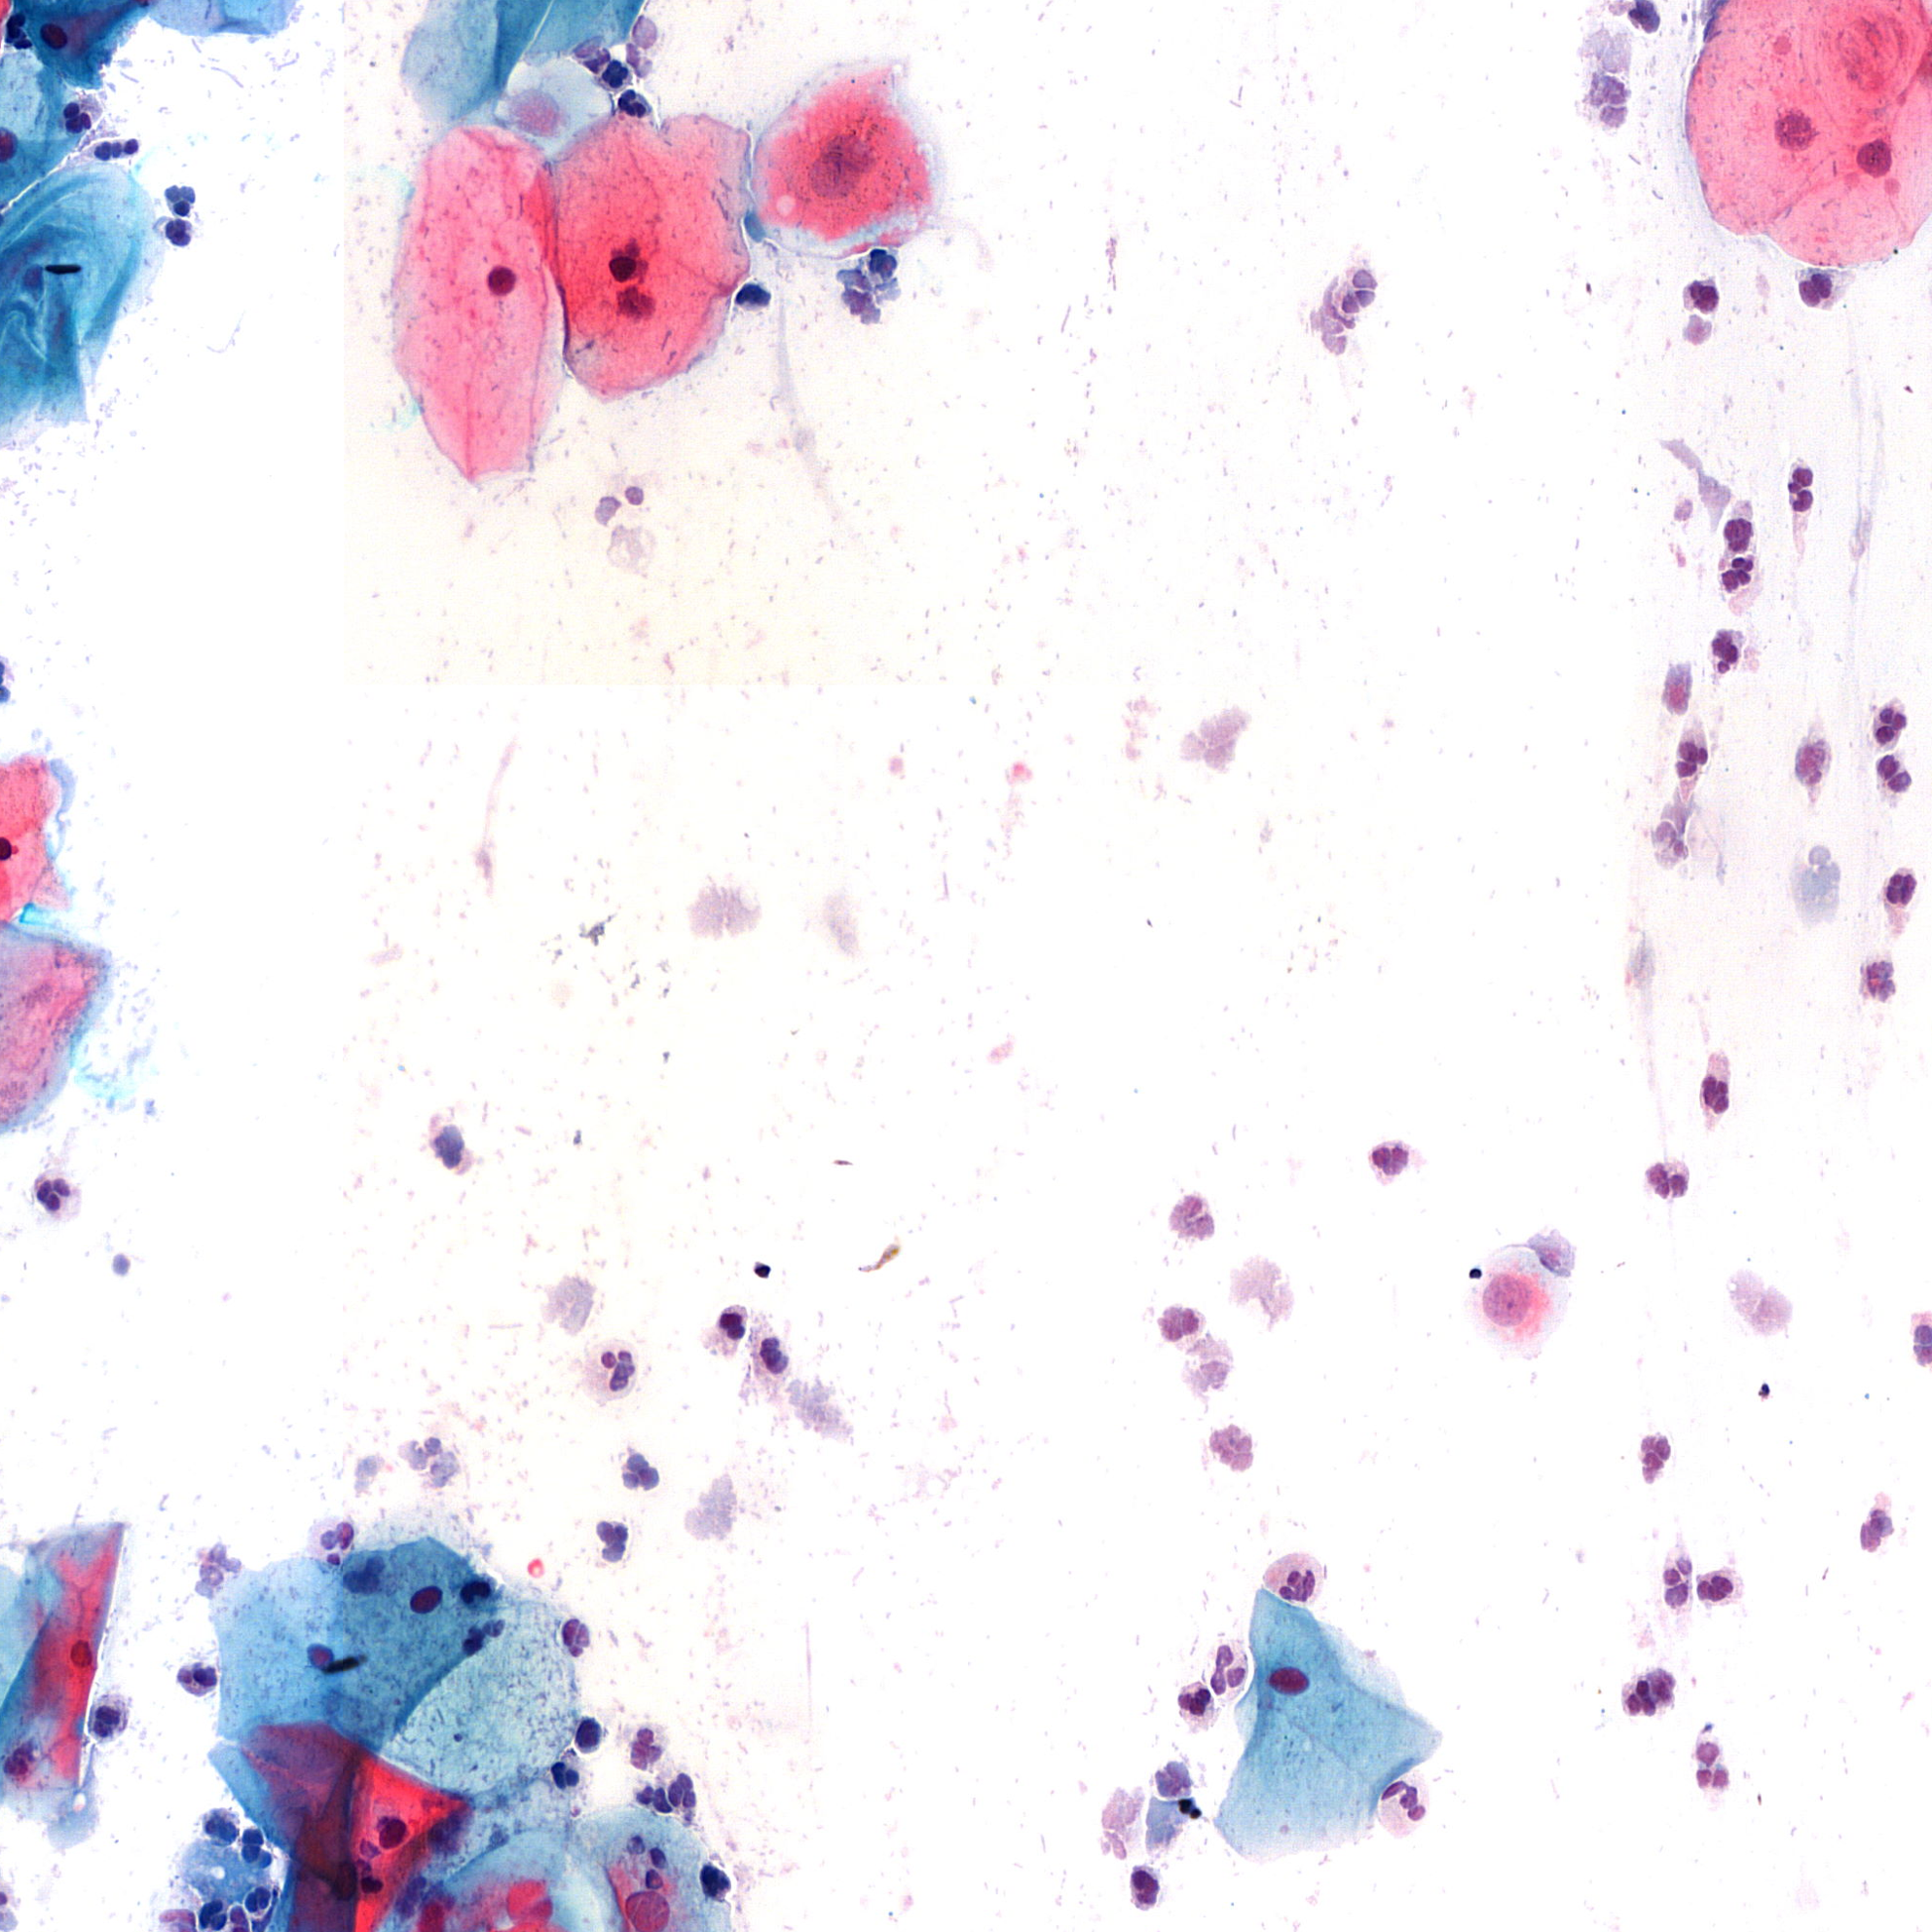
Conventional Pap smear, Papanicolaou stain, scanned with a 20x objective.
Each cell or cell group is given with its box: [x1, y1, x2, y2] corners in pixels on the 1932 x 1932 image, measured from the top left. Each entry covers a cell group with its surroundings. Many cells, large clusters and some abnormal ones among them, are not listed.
Abnormal cells (epithelial cell abnormality) at [325, 0, 732, 191]
Negative for intraepithelial lesion or malignancy (NILM) at [0, 42, 242, 505]
Negative for intraepithelial lesion or malignancy (NILM) at [303, 69, 839, 581]